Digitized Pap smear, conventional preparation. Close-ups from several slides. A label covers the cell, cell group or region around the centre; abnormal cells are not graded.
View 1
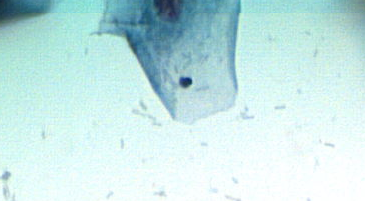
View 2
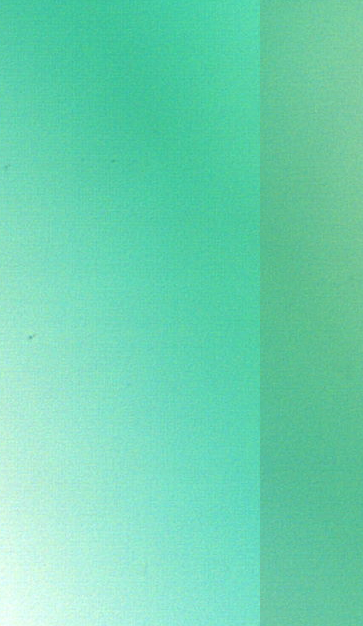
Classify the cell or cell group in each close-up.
View 1: not interpretable
View 2: not interpretable